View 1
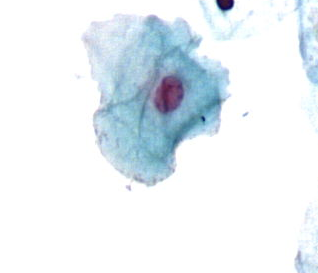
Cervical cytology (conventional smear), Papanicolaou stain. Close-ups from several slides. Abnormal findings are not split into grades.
Screening result: normal cells (NILM)
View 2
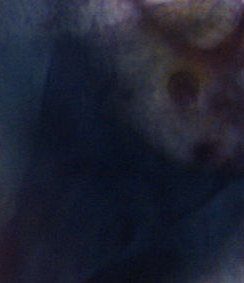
Screening result: not interpretable
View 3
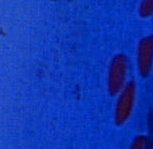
Screening result: not interpretable
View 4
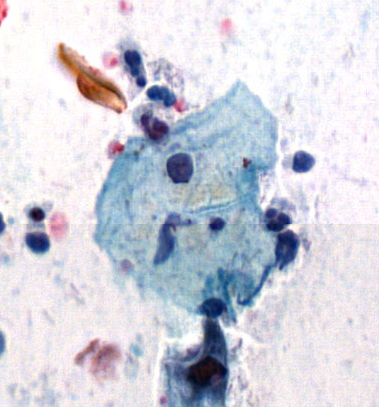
Screening result: normal cells (NILM)
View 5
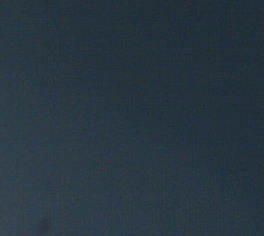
Screening result: not interpretable